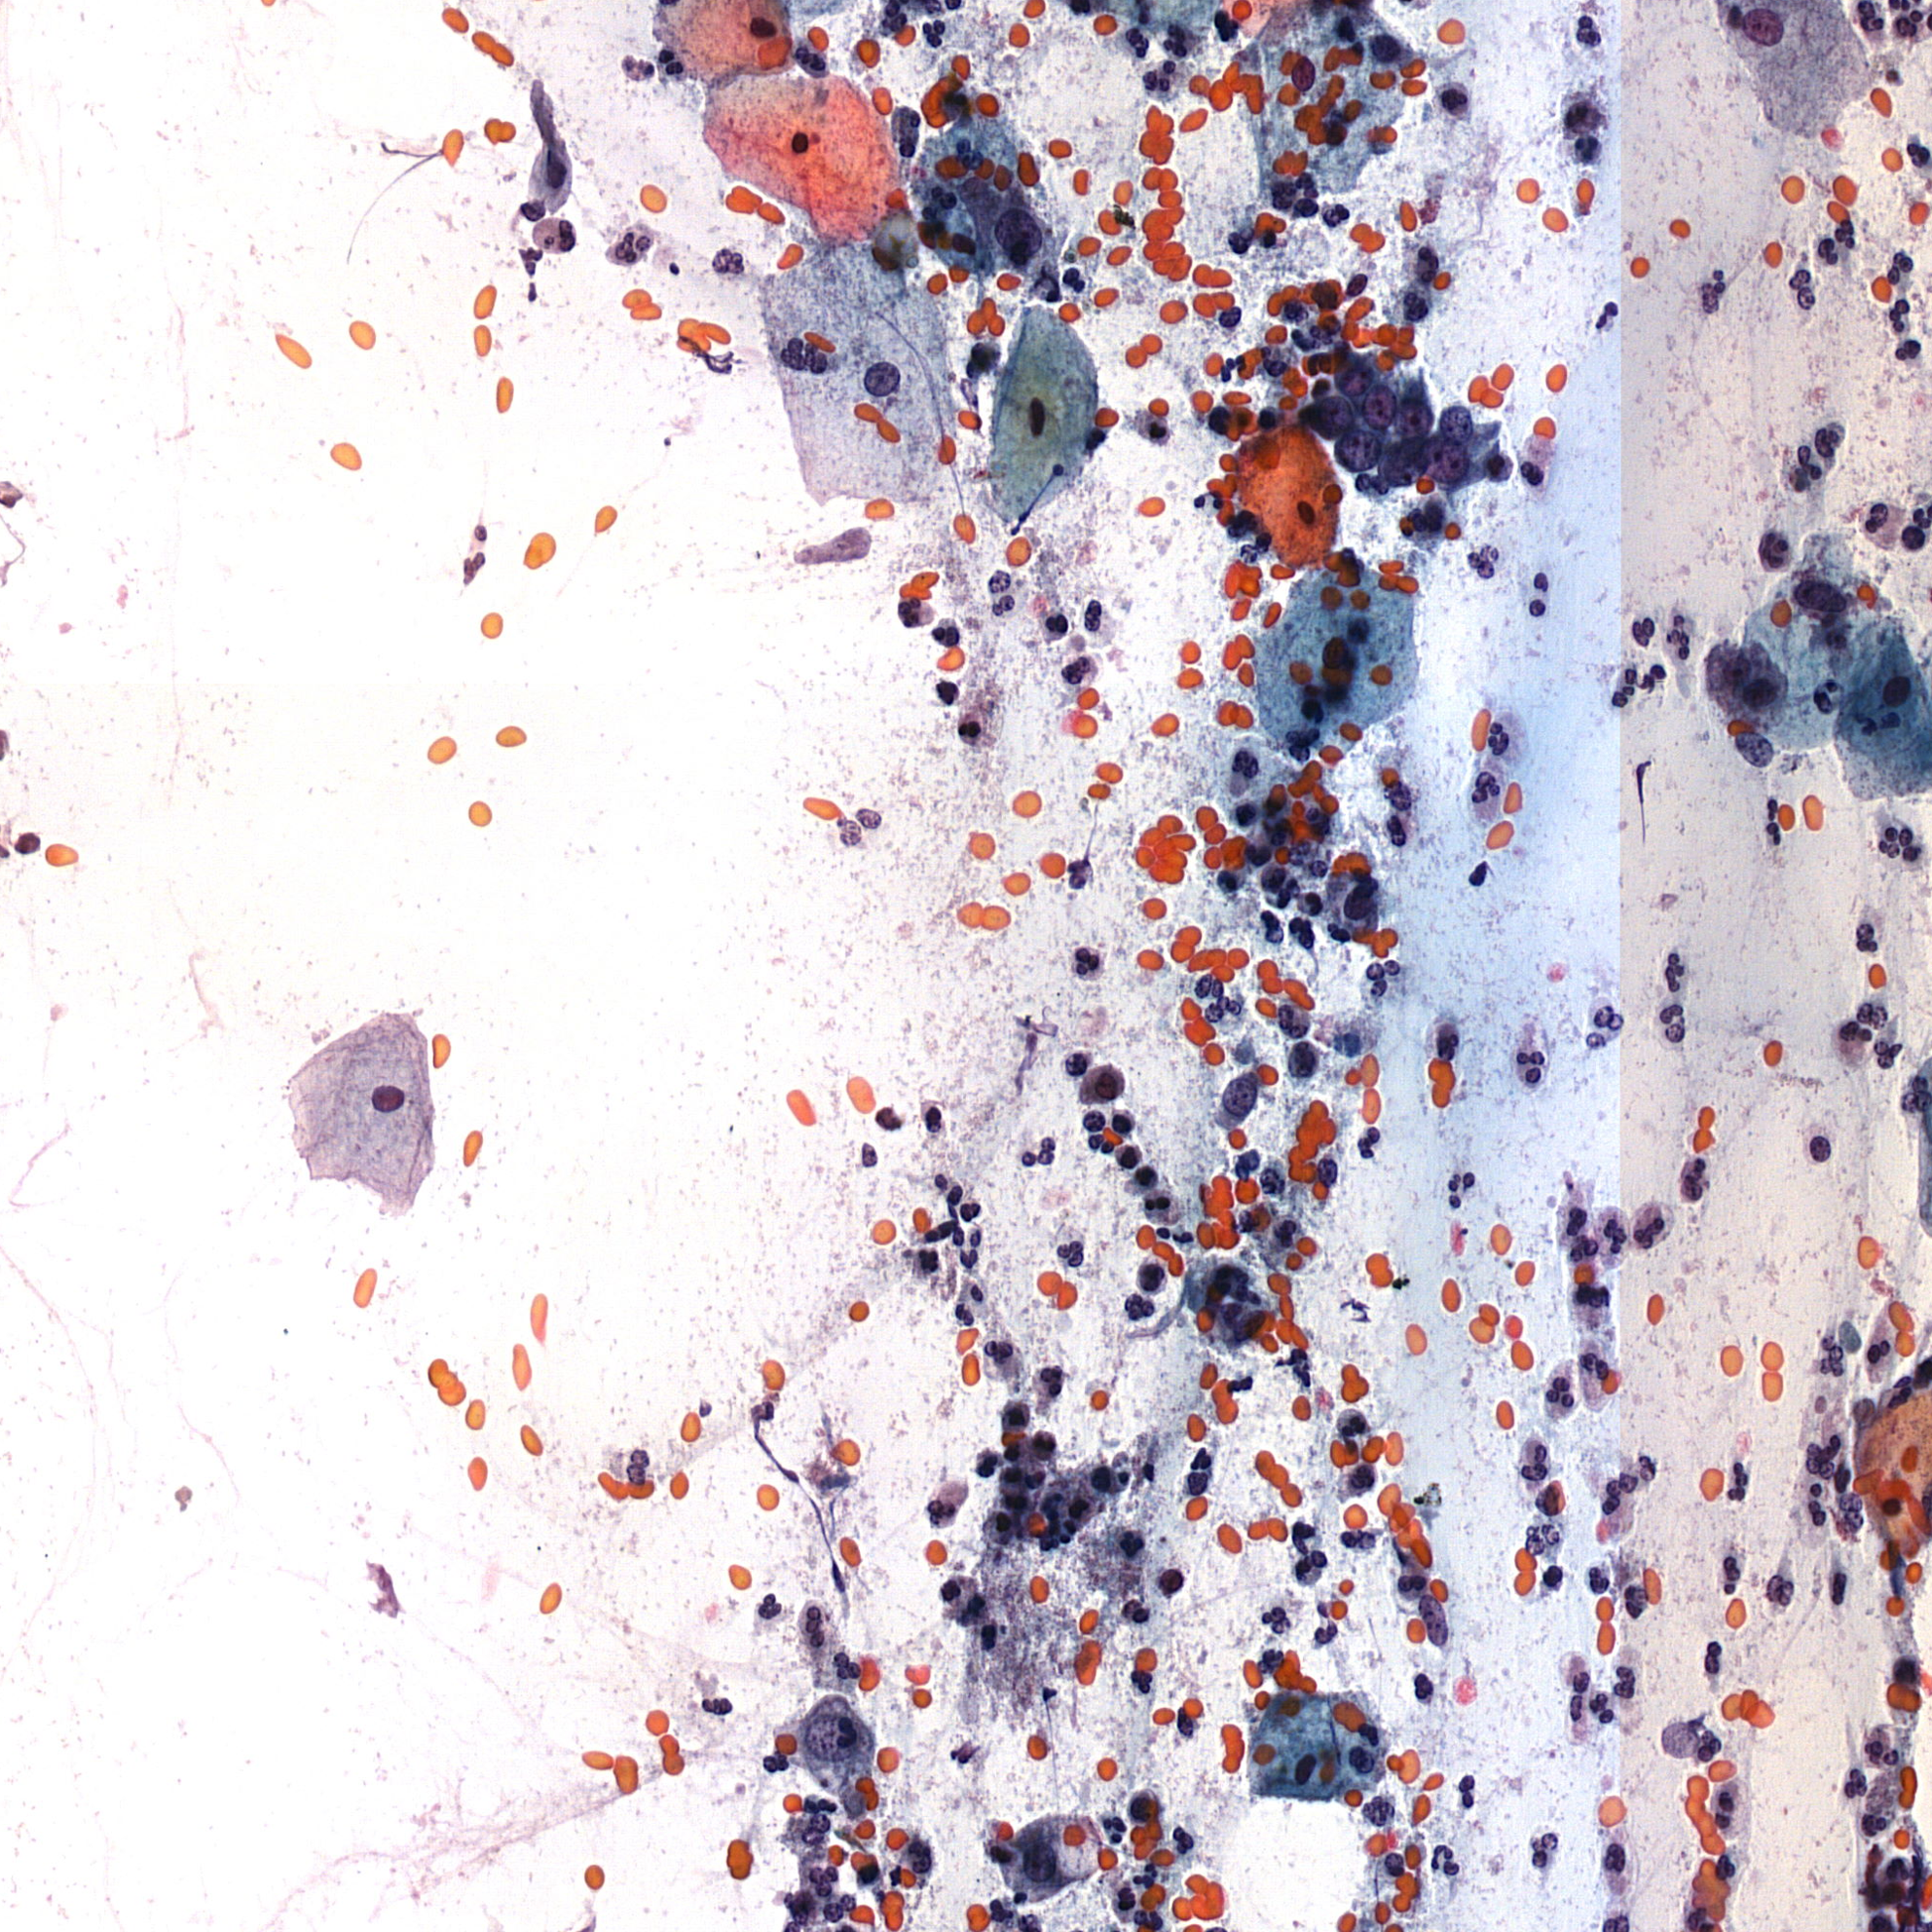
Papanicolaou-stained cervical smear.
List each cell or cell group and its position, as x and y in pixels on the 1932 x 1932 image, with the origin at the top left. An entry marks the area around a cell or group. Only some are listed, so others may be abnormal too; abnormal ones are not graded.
1. Not interpretable: x=1160, y=8
2. Normal cells (NILM): x=1802, y=55
3. Normal cells (NILM): x=1325, y=128
4. Normal cells (NILM): x=1335, y=656
5. Normal cells (NILM): x=359, y=1109
6. Not interpretable: x=1466, y=1147
7. Not interpretable: x=1115, y=1577
8. Normal cells (NILM): x=1307, y=1754